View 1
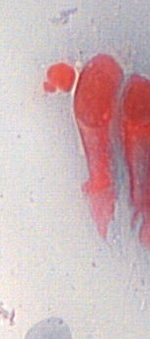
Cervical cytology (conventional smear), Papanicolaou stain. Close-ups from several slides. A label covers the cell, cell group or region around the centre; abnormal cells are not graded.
Screening result: unsuitable for assessment
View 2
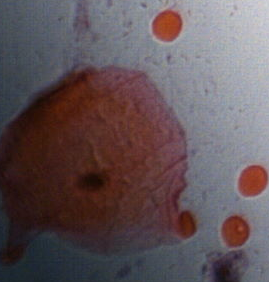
Screening result: negative for intraepithelial lesion or malignancy (NILM)
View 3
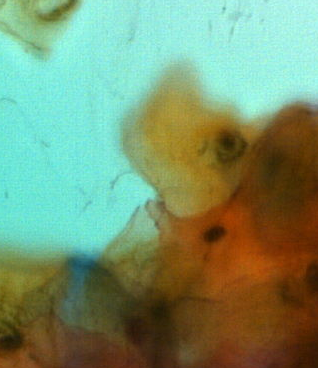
Screening result: unsuitable for assessment